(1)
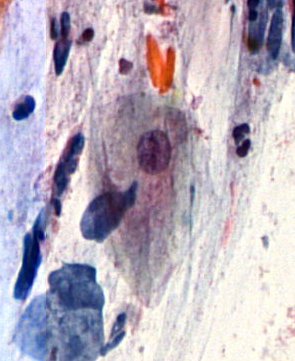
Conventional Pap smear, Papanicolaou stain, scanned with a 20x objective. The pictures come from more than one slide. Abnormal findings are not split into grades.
Seen here: negative for intraepithelial lesion or malignancy (NILM).
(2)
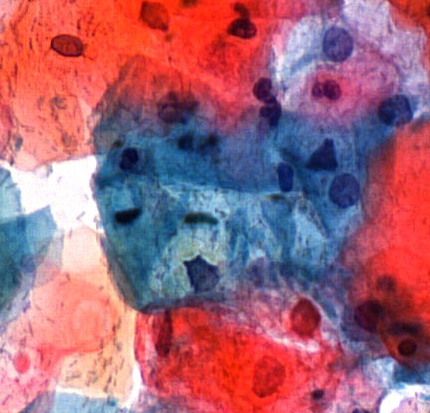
Classified as negative for intraepithelial lesion or malignancy (NILM).
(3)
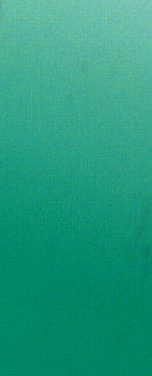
Classified as not suitable for evaluation.